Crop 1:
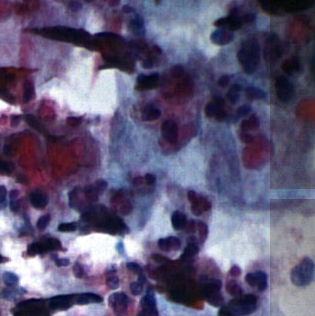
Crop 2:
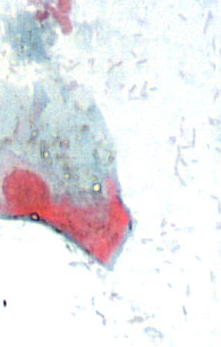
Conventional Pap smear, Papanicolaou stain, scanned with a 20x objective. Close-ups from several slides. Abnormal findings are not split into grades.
Crop 1: unsuitable for assessment
Crop 2: unsuitable for assessment